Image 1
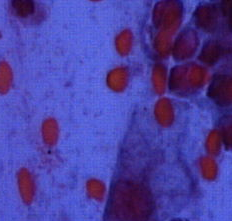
Papanicolaou-stained cervical smear.
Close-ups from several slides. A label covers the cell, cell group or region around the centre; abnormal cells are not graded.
Classified as unsuitable for assessment.
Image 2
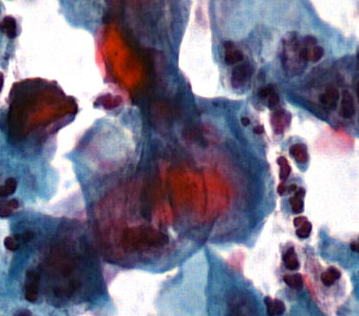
Classified as epithelial cell abnormality.
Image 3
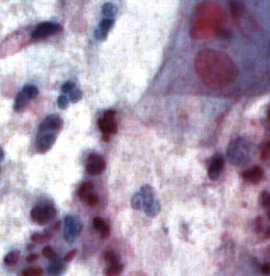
Seen here: unsuitable for assessment.
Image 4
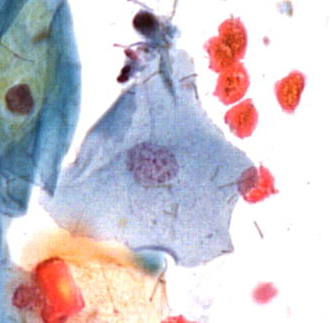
Seen here: negative for intraepithelial lesion or malignancy (NILM).
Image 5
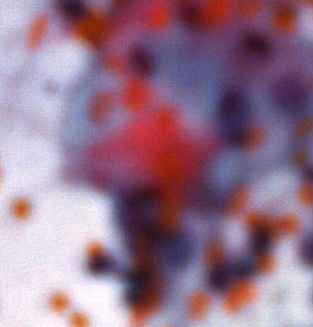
Seen here: unsuitable for assessment.
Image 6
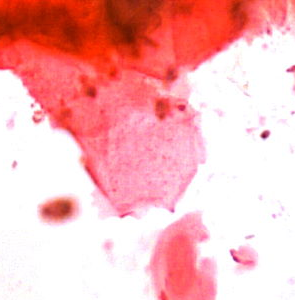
Interpretation: unsuitable for assessment.